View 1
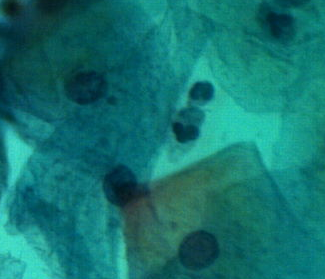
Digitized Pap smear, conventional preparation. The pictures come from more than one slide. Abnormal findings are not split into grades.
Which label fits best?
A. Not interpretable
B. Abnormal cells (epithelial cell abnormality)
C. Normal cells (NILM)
C. Normal cells (NILM)
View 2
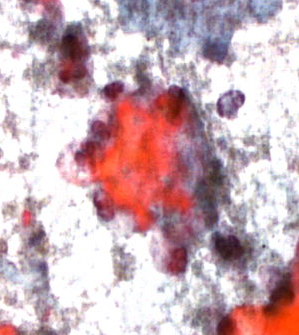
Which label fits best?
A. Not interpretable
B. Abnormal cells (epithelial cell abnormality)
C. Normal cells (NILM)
A. Not interpretable